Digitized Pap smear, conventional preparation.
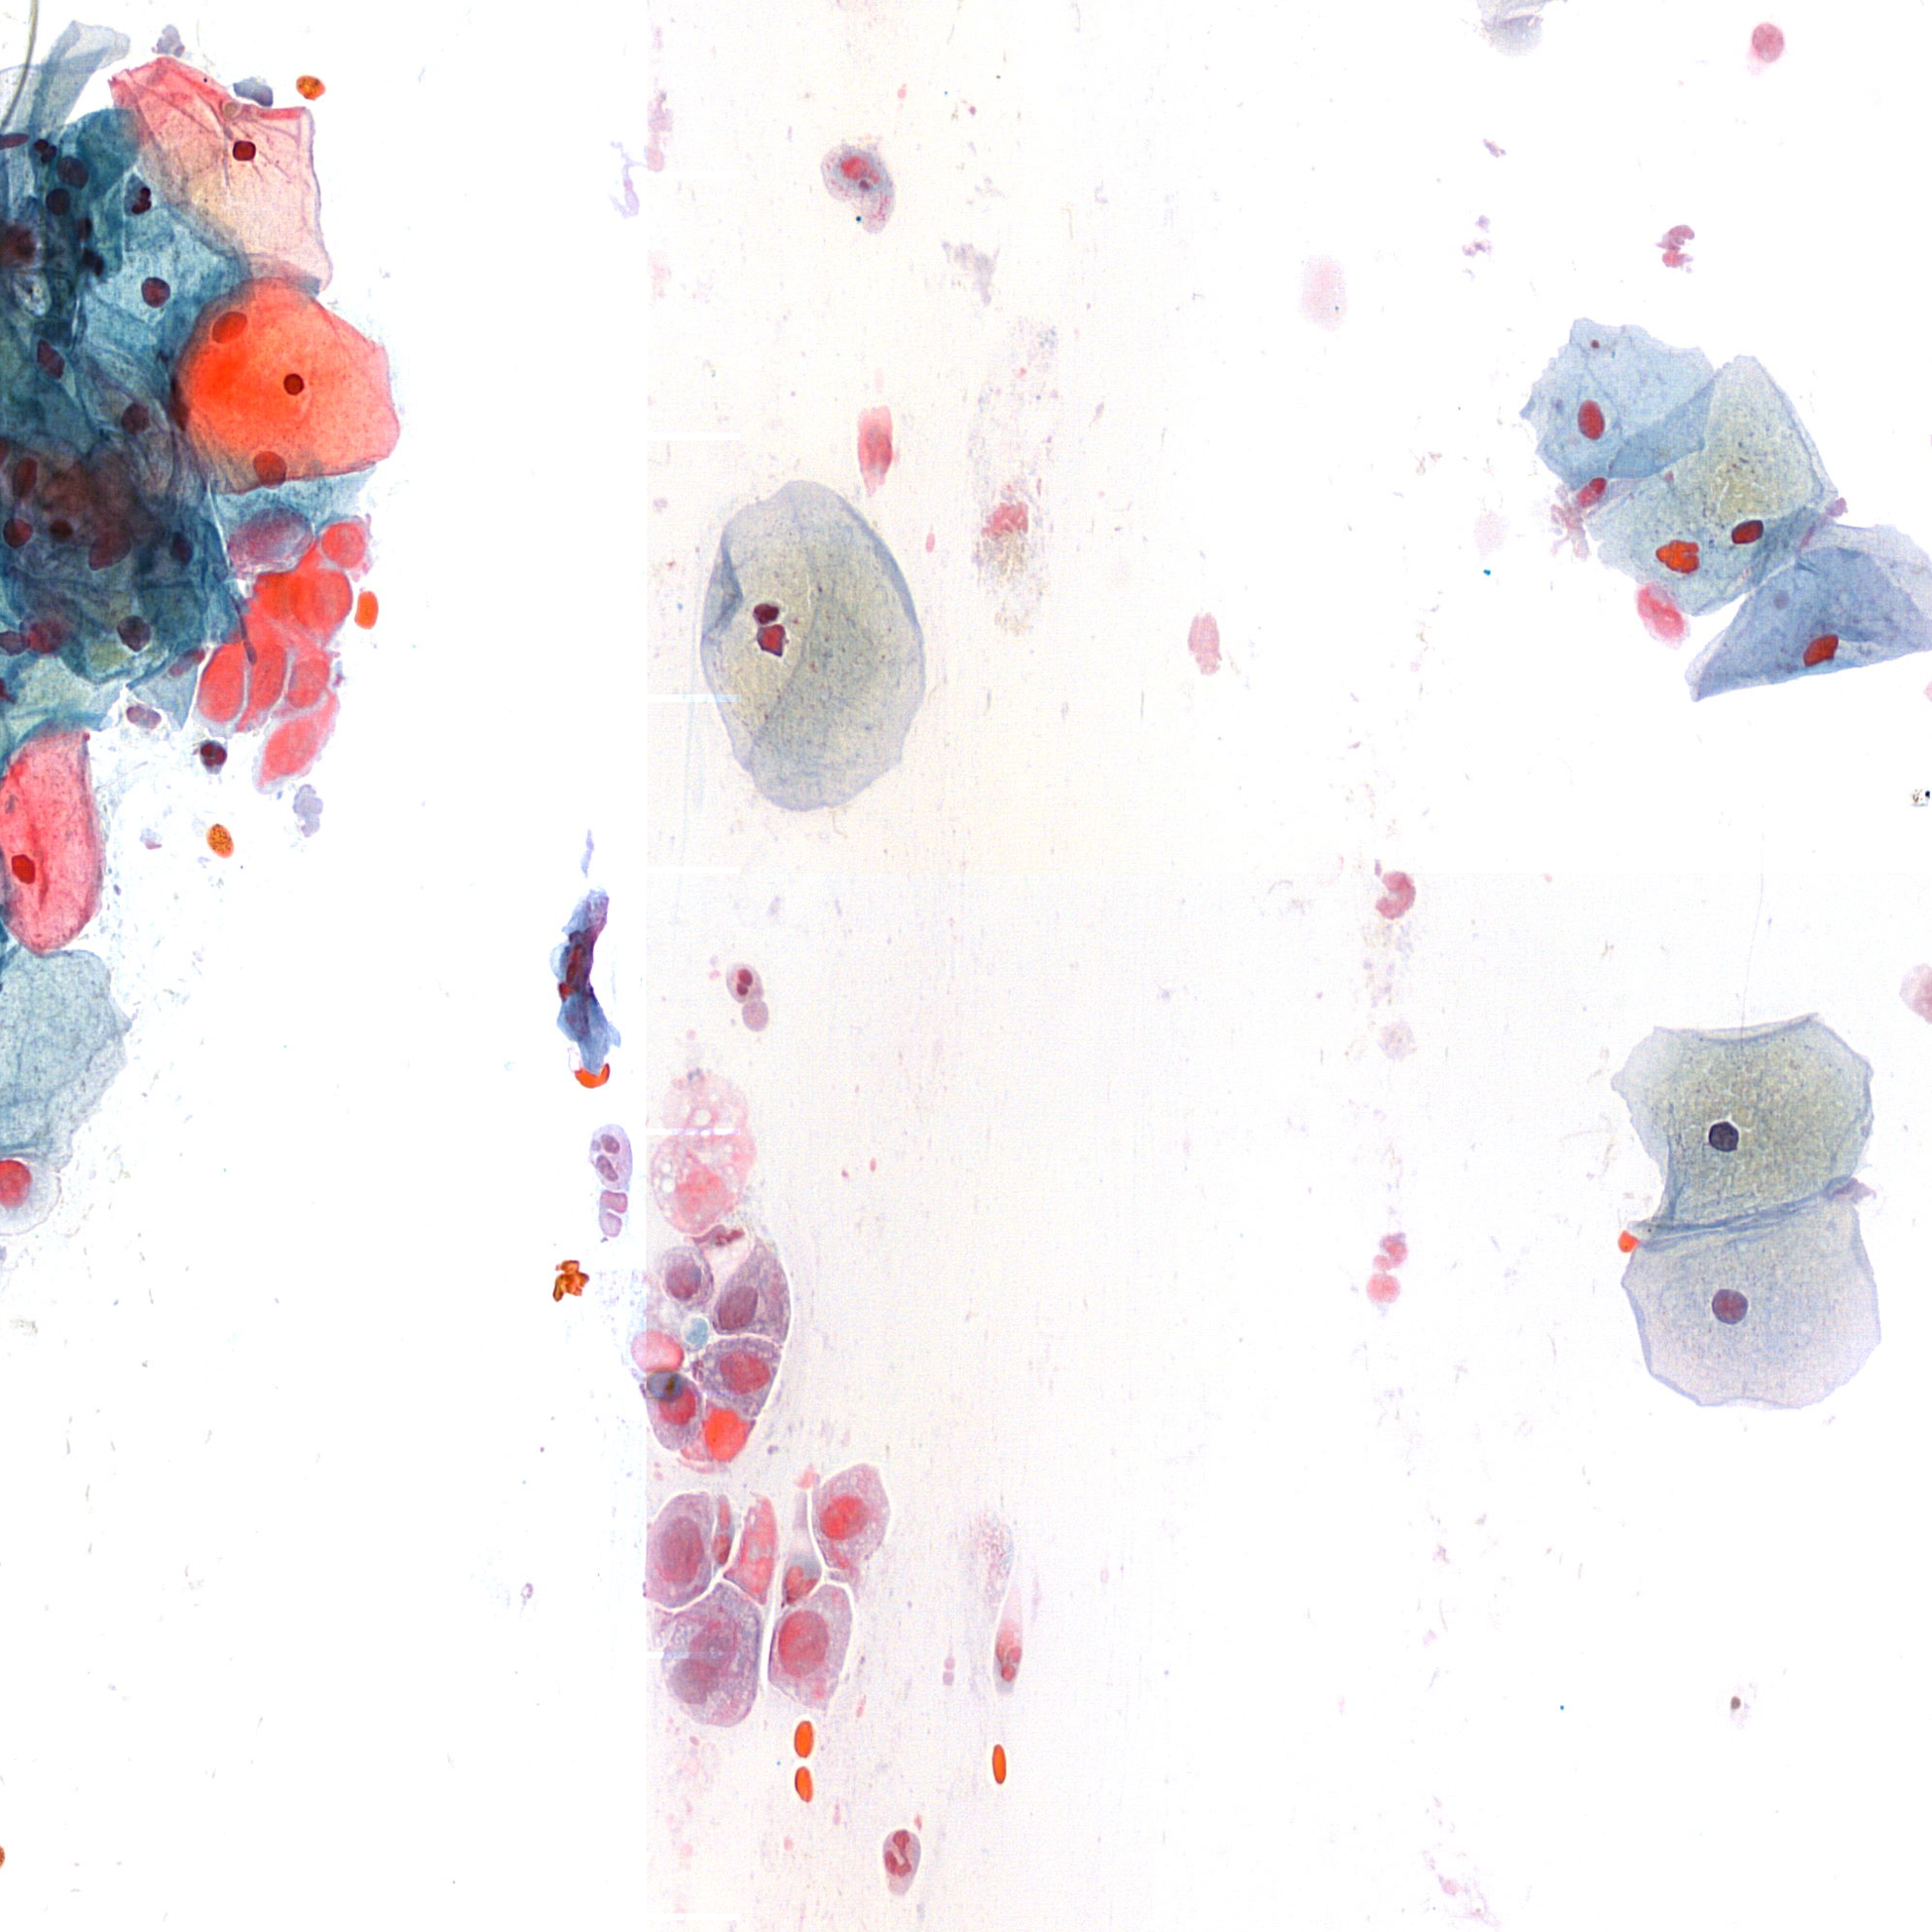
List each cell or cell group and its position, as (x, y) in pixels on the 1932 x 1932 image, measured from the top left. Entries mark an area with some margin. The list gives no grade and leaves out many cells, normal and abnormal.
Normal cells (NILM) at (19, 181)
Normal cells (NILM) at (283, 390)
Normal cells (NILM) at (1630, 428)
Normal cells (NILM) at (179, 467)
Abnormal epithelial cells at (258, 653)
Normal cells (NILM) at (54, 828)
Abnormal epithelial cells at (710, 1335)
Abnormal epithelial cells at (746, 1602)